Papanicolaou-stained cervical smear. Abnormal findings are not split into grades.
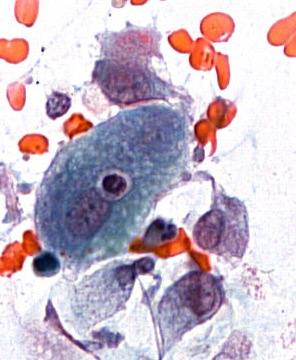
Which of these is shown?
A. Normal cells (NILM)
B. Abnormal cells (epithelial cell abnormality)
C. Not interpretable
A. Normal cells (NILM)